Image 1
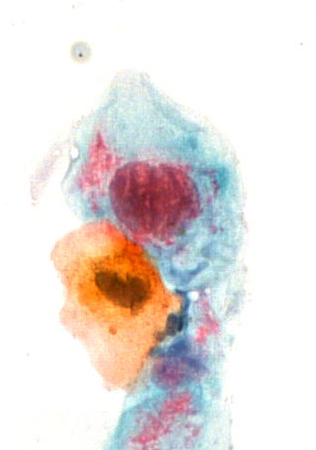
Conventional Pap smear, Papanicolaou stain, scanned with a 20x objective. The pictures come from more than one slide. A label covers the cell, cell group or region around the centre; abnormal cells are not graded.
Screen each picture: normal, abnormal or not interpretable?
Interpretation: abnormal cells (epithelial cell abnormality).
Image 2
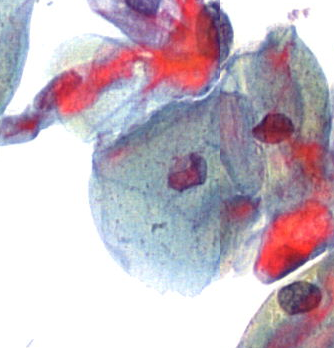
Classified as abnormal cells (epithelial cell abnormality).
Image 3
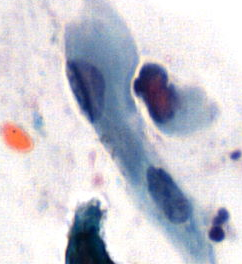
Read as abnormal cells (epithelial cell abnormality).